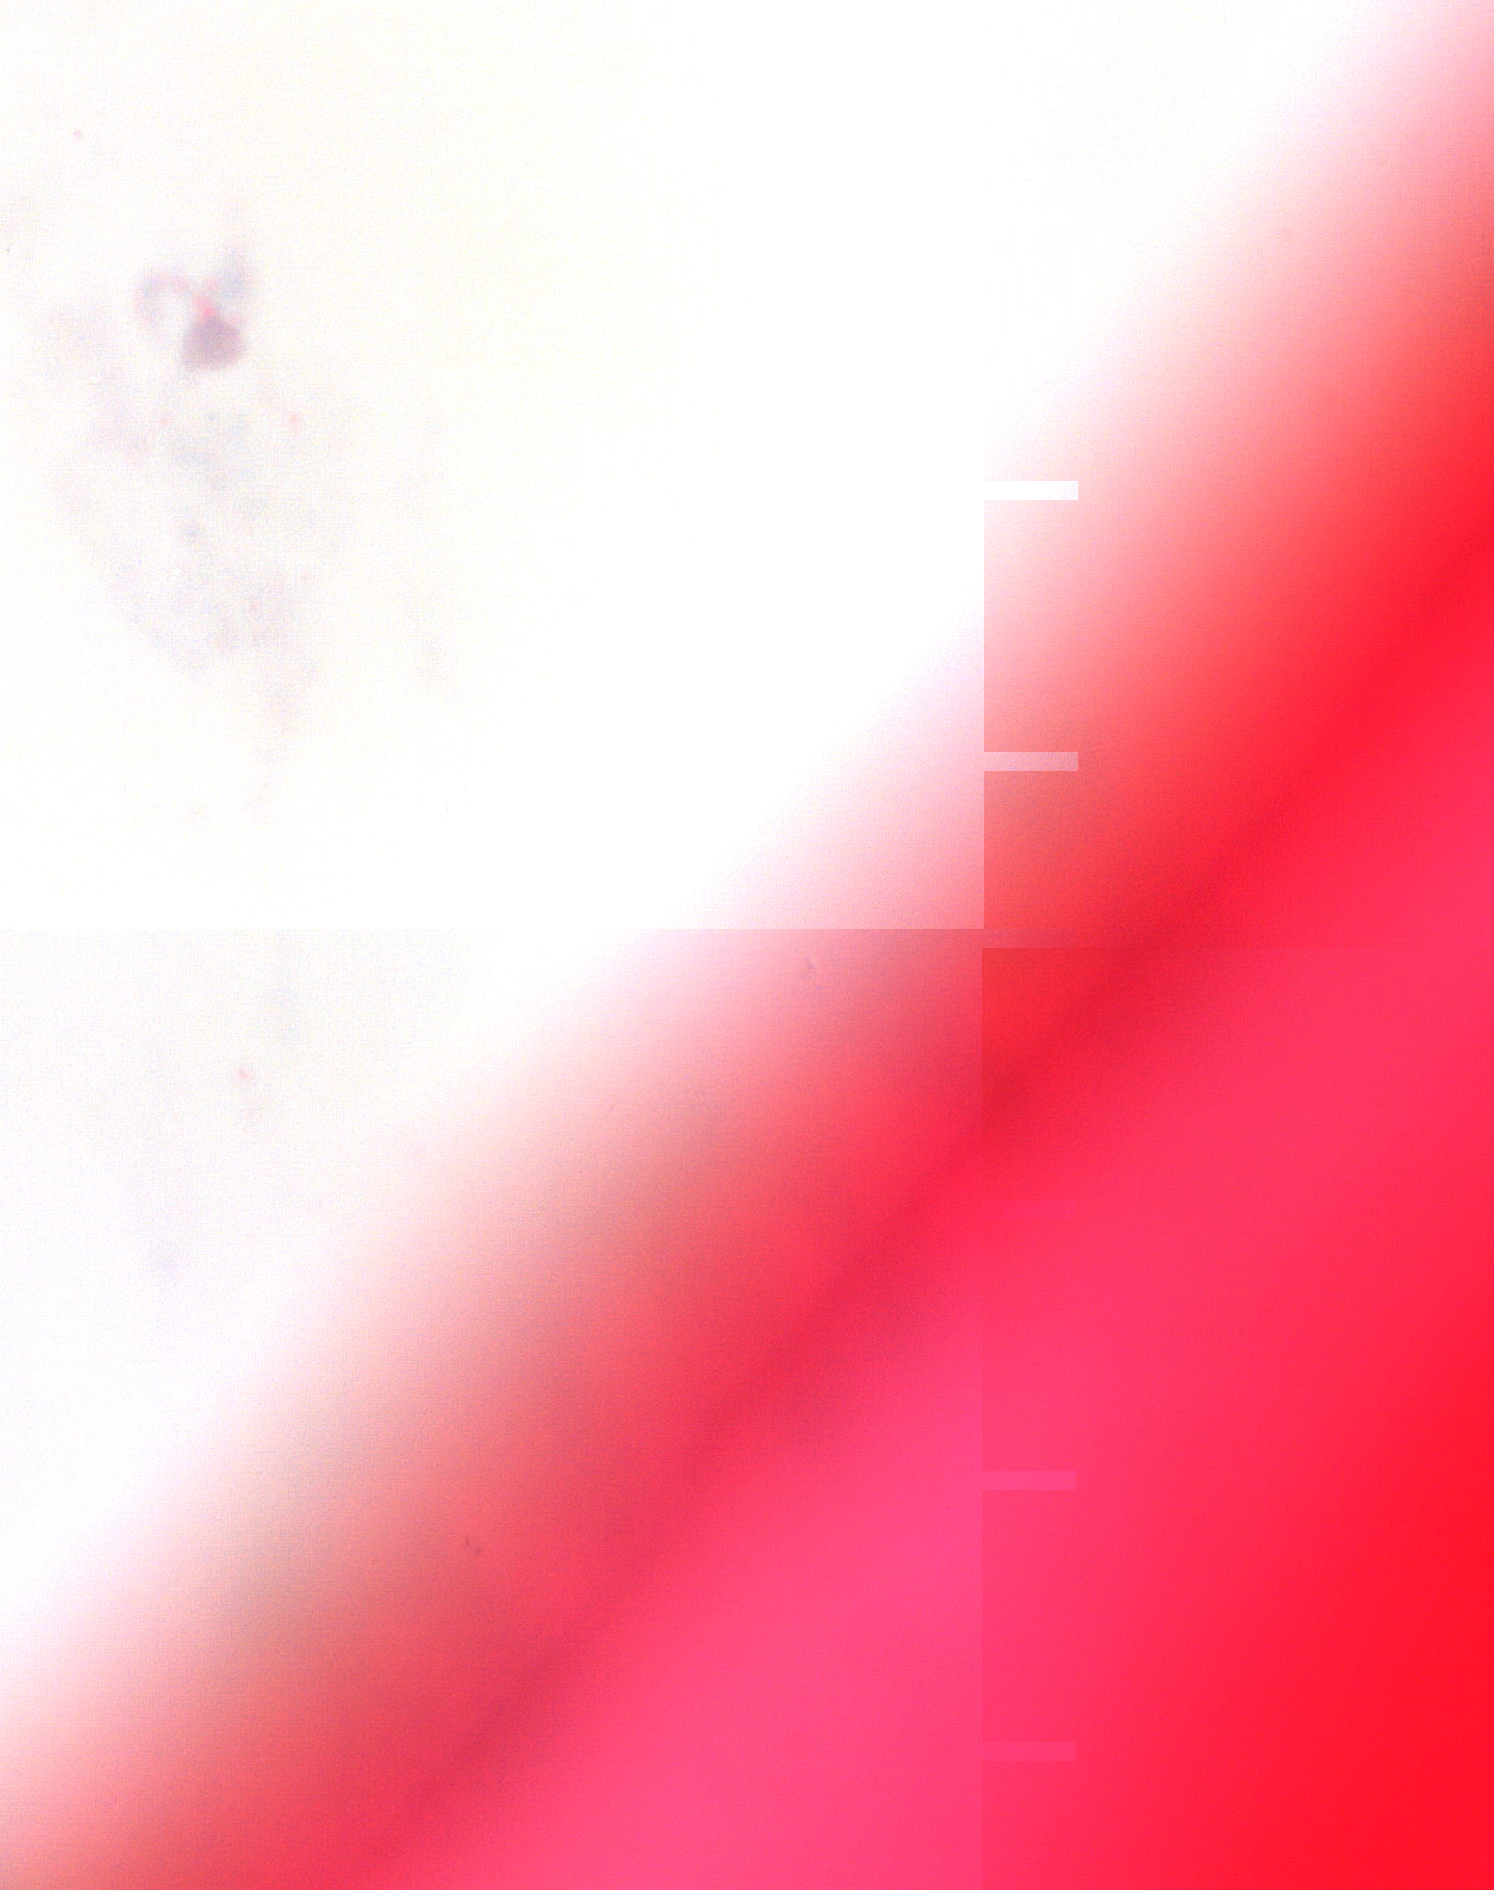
Conventional Pap smear, Papanicolaou stain, scanned with a 20x objective.
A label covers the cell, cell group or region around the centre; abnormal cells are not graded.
Classified as not interpretable.